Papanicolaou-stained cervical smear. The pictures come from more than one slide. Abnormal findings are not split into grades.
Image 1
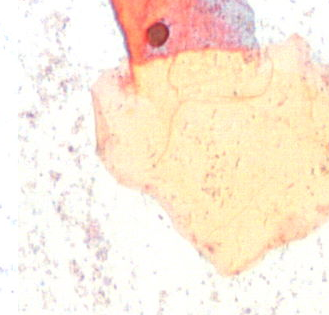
Screening result: not interpretable
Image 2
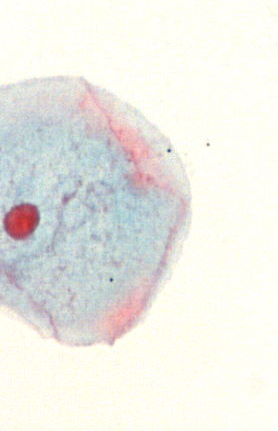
Screening result: not interpretable
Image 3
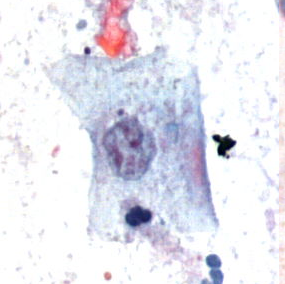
Screening result: not interpretable
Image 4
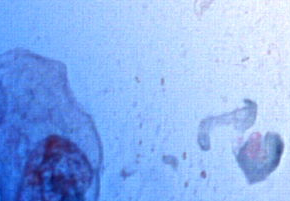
Screening result: epithelial cell abnormality
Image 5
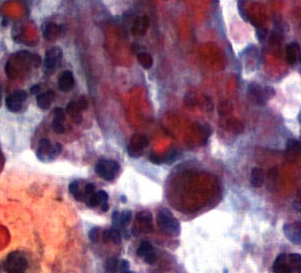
Screening result: epithelial cell abnormality
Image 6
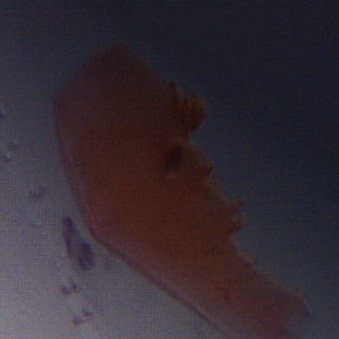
Screening result: not interpretable